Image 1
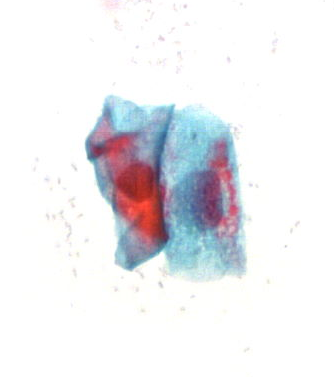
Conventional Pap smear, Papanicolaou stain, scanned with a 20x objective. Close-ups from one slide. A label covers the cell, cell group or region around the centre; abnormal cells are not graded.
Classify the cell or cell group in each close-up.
Classified as epithelial cell abnormality.
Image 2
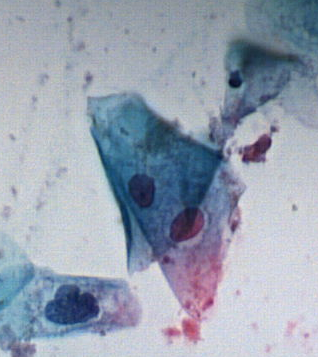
Classified as epithelial cell abnormality.
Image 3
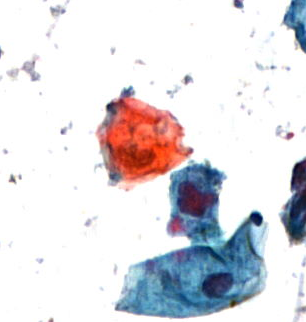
Epithelial cell abnormality.
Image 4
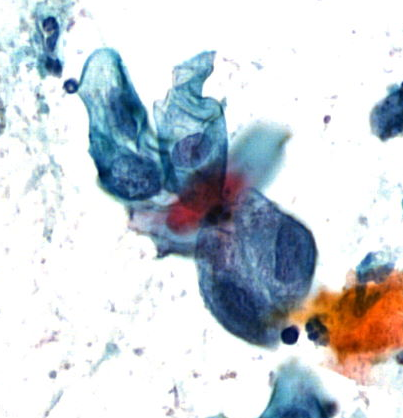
Seen here: epithelial cell abnormality.
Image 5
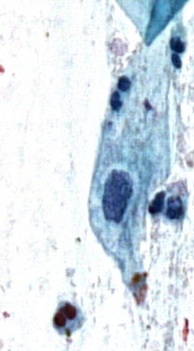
Read as epithelial cell abnormality.